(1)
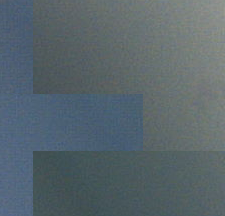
Cervical cytology (conventional smear), Papanicolaou stain.
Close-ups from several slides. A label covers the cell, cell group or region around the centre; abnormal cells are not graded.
Interpretation: not suitable for evaluation.
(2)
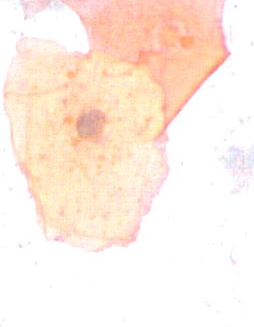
Classified as negative for intraepithelial lesion or malignancy (NILM).
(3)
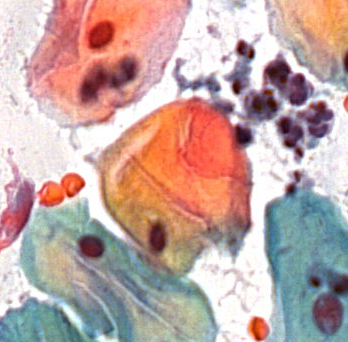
Read as negative for intraepithelial lesion or malignancy (NILM).
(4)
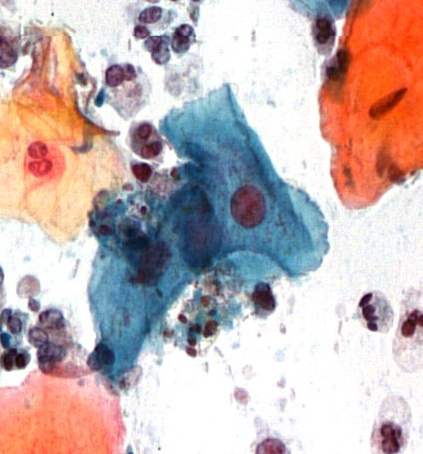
Classified as negative for intraepithelial lesion or malignancy (NILM).
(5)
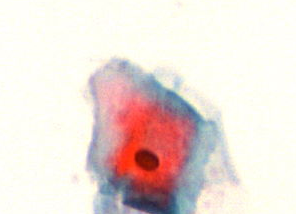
Seen here: negative for intraepithelial lesion or malignancy (NILM).